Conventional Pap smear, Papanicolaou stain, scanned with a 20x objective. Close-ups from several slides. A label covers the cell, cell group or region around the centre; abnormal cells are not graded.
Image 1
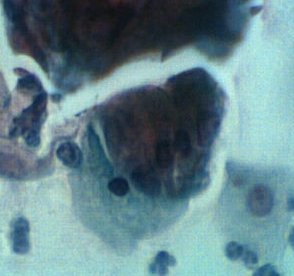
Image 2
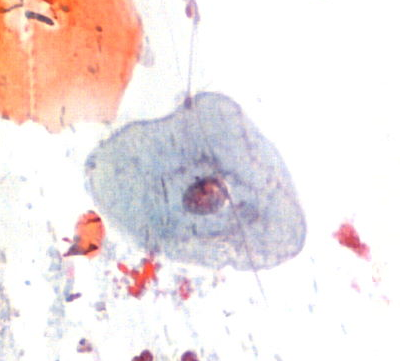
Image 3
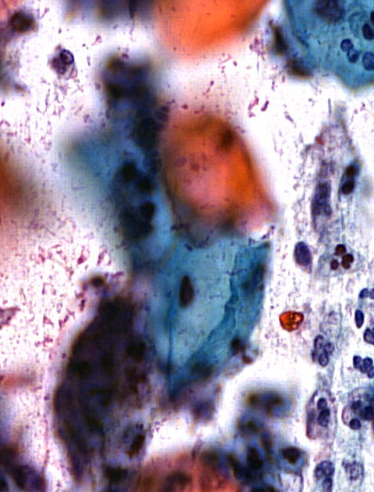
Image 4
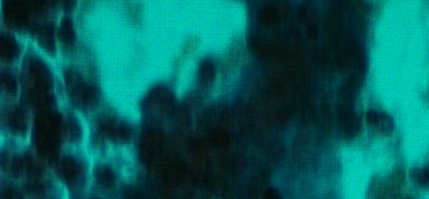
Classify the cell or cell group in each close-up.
Image 1: normal cells (NILM)
Image 2: normal cells (NILM)
Image 3: not suitable for evaluation
Image 4: not suitable for evaluation